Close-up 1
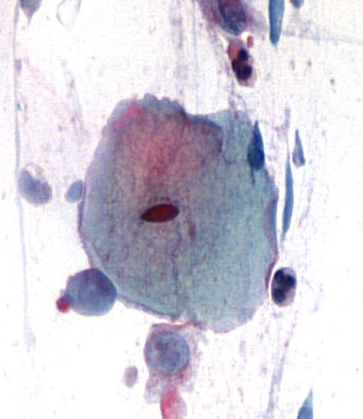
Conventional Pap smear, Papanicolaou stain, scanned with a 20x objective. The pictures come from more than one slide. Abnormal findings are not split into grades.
Normal, NILM.
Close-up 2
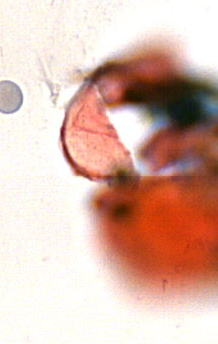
Read as not suitable for evaluation.
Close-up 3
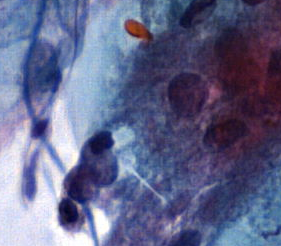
Classified as abnormal epithelial cells.
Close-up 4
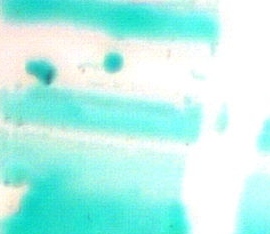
Seen here: not suitable for evaluation.
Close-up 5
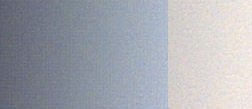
Not suitable for evaluation.
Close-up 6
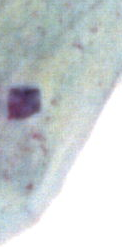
Not suitable for evaluation.